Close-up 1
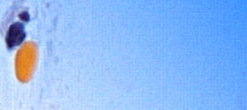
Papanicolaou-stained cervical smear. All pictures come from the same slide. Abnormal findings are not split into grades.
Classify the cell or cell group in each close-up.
Read as not suitable for evaluation.
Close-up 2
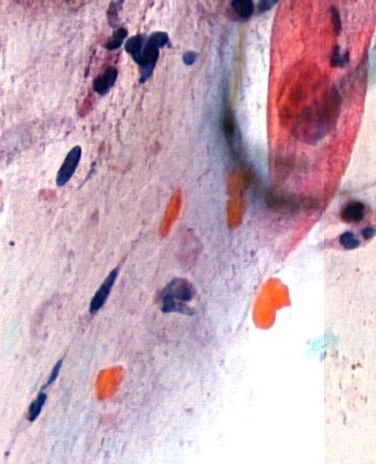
Classified as abnormal cells (epithelial cell abnormality).
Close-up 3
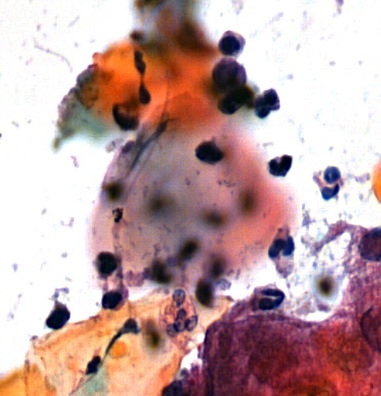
Classified as abnormal cells (epithelial cell abnormality).
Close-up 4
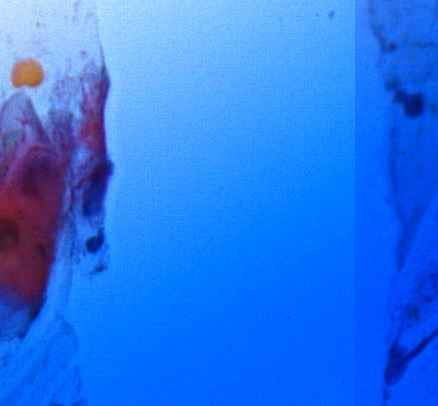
Not suitable for evaluation.
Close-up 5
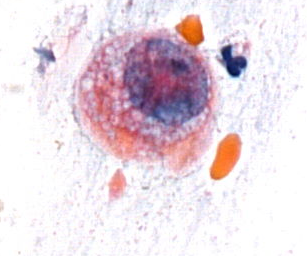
Not suitable for evaluation.
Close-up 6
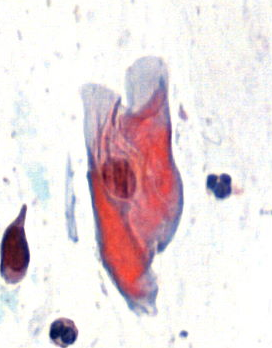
Interpretation: normal, NILM.